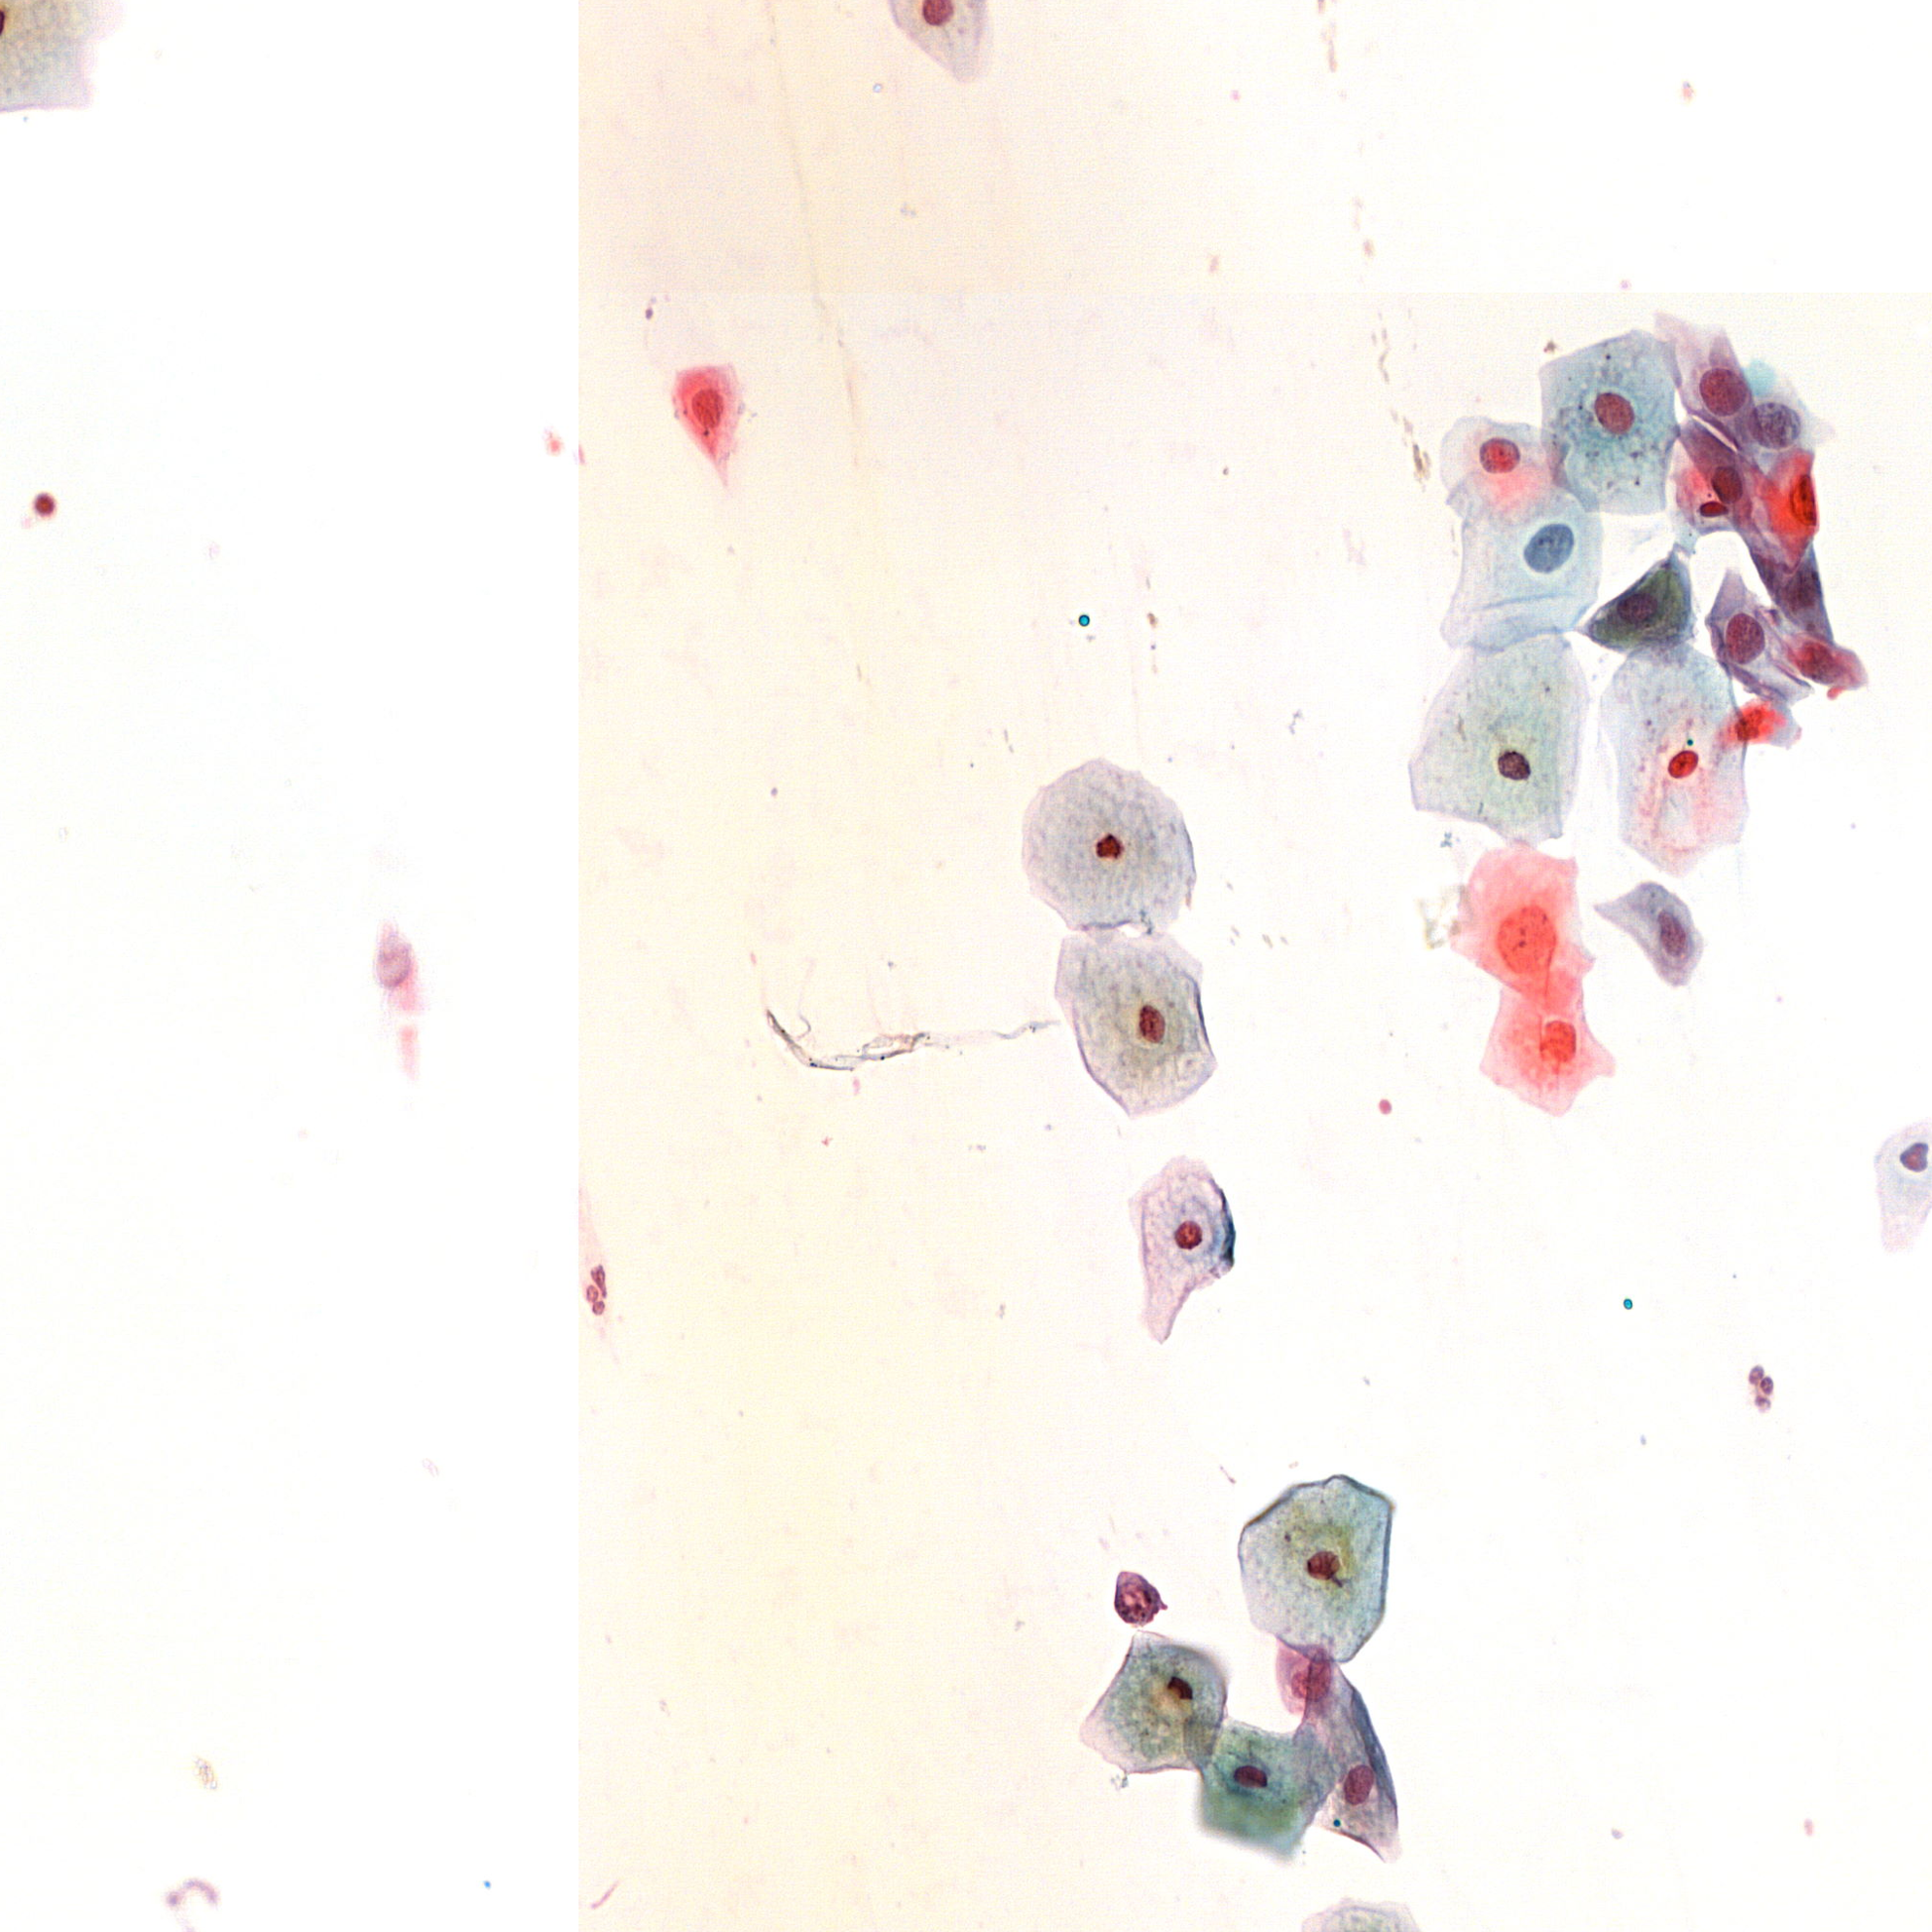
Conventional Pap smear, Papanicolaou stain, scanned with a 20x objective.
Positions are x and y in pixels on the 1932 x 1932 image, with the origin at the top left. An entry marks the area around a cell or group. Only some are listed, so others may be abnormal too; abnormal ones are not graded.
No epithelial abnormality (NILM): x=1096, y=833; x=1137, y=1032; x=1179, y=1235; x=1359, y=1876